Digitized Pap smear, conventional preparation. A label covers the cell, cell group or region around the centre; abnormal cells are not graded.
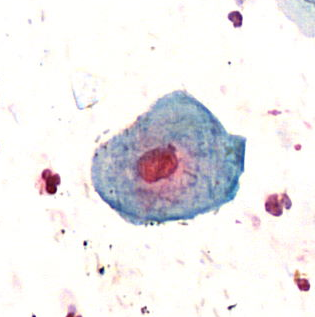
Normal, NILM.